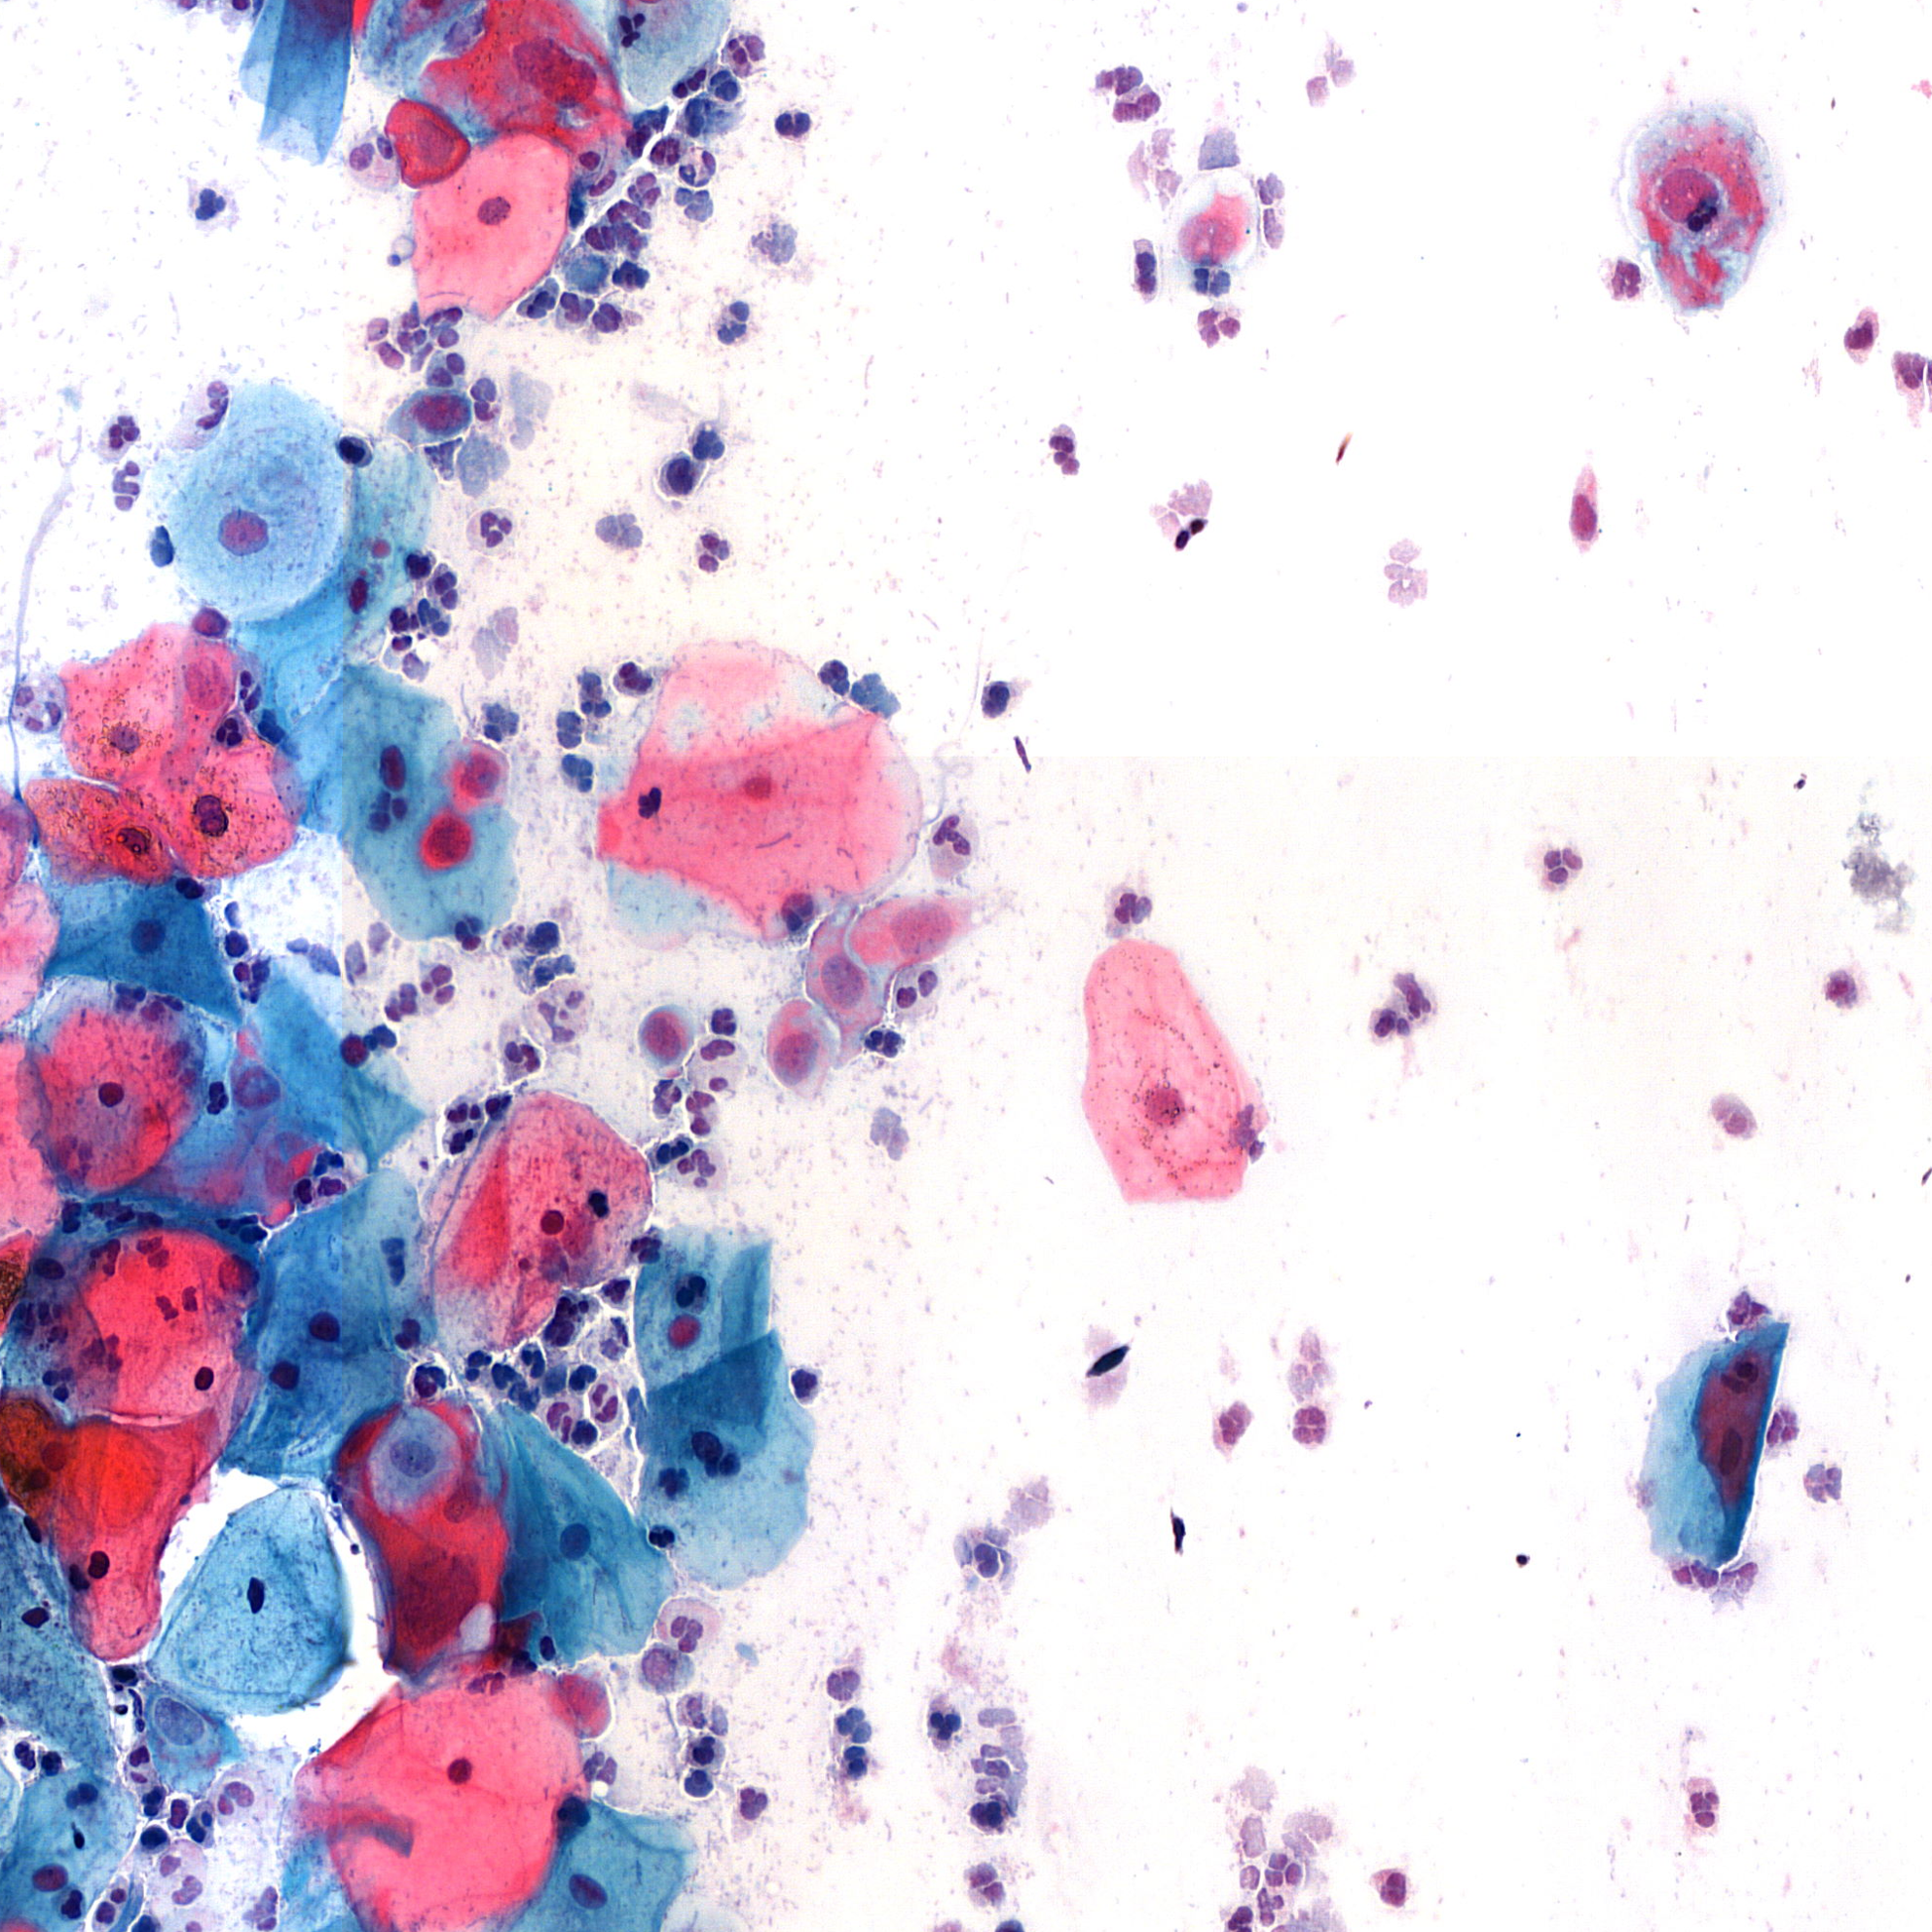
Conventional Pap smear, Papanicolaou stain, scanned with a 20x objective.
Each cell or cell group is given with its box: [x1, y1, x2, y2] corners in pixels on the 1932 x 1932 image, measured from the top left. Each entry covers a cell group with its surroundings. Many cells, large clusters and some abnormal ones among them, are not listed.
- [985, 839, 1353, 1298]: no epithelial abnormality (NILM)